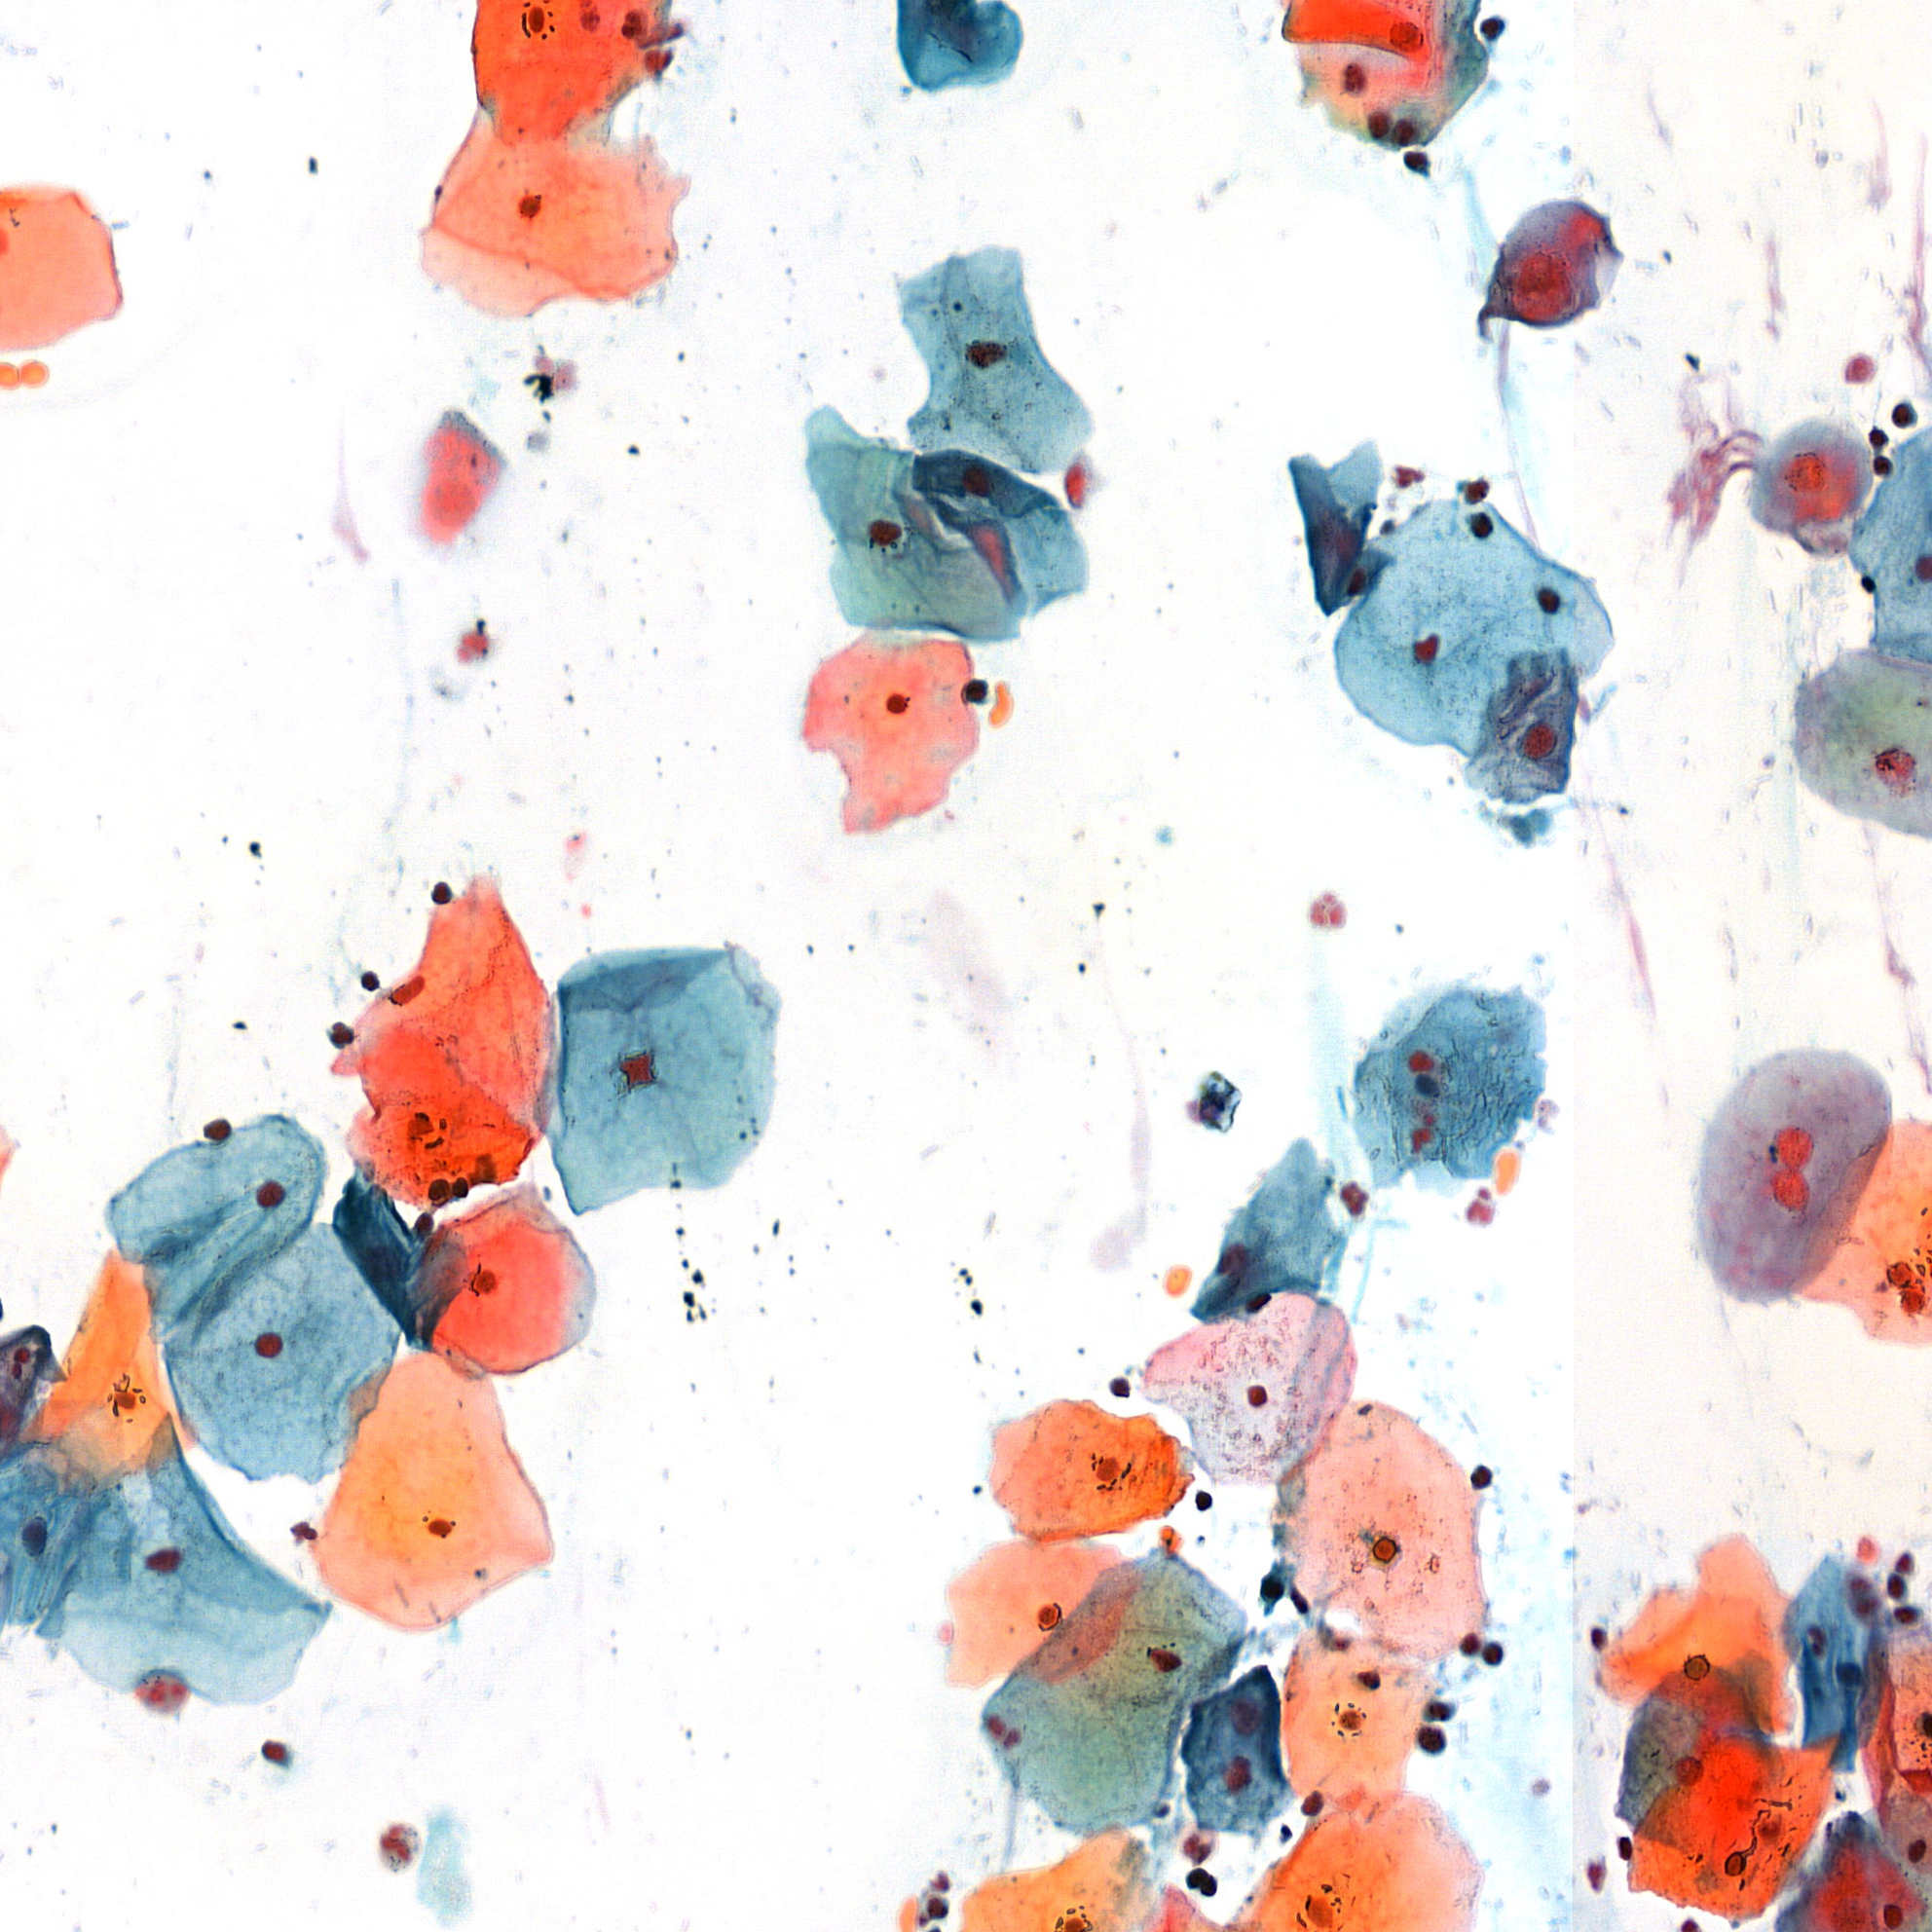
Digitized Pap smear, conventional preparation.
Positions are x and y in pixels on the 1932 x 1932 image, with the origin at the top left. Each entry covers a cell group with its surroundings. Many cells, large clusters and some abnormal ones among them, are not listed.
1. Epithelial cell abnormality: x=1549, y=264
2. Normal cells (NILM): x=1456, y=627
3. Normal cells (NILM): x=657, y=1076
4. Normal cells (NILM): x=1270, y=1239
5. Normal cells (NILM): x=281, y=1297
6. Normal cells (NILM): x=205, y=1526
7. Normal cells (NILM): x=1859, y=1655
8. Normal cells (NILM): x=1137, y=1692
9. Normal cells (NILM): x=1861, y=1866